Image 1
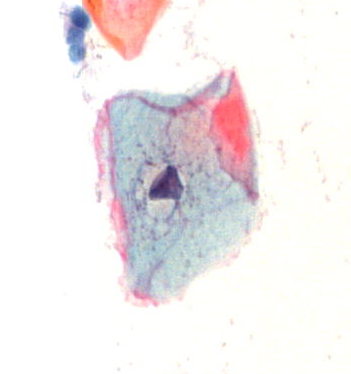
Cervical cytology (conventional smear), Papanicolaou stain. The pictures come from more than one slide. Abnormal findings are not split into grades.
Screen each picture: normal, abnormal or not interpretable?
Classified as normal, NILM.
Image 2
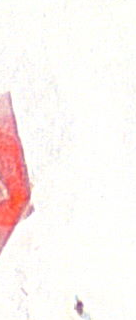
Classified as unsuitable for assessment.
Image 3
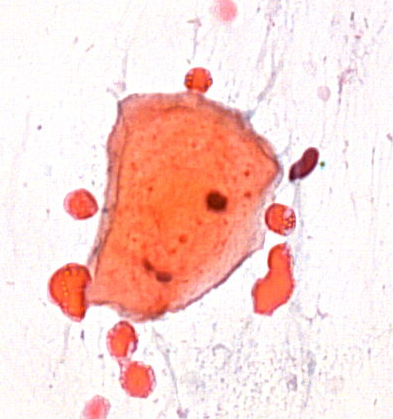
Normal, NILM.
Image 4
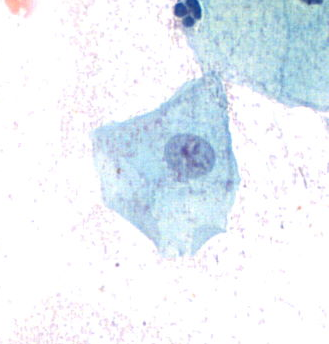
Classified as normal, NILM.
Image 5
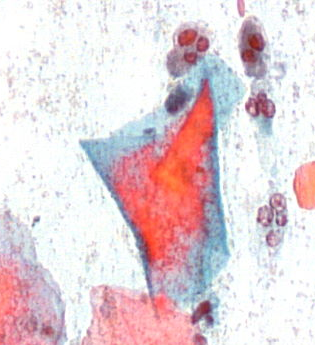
Unsuitable for assessment.
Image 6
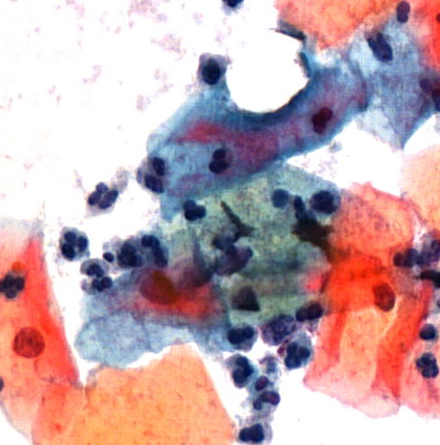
Seen here: normal, NILM.